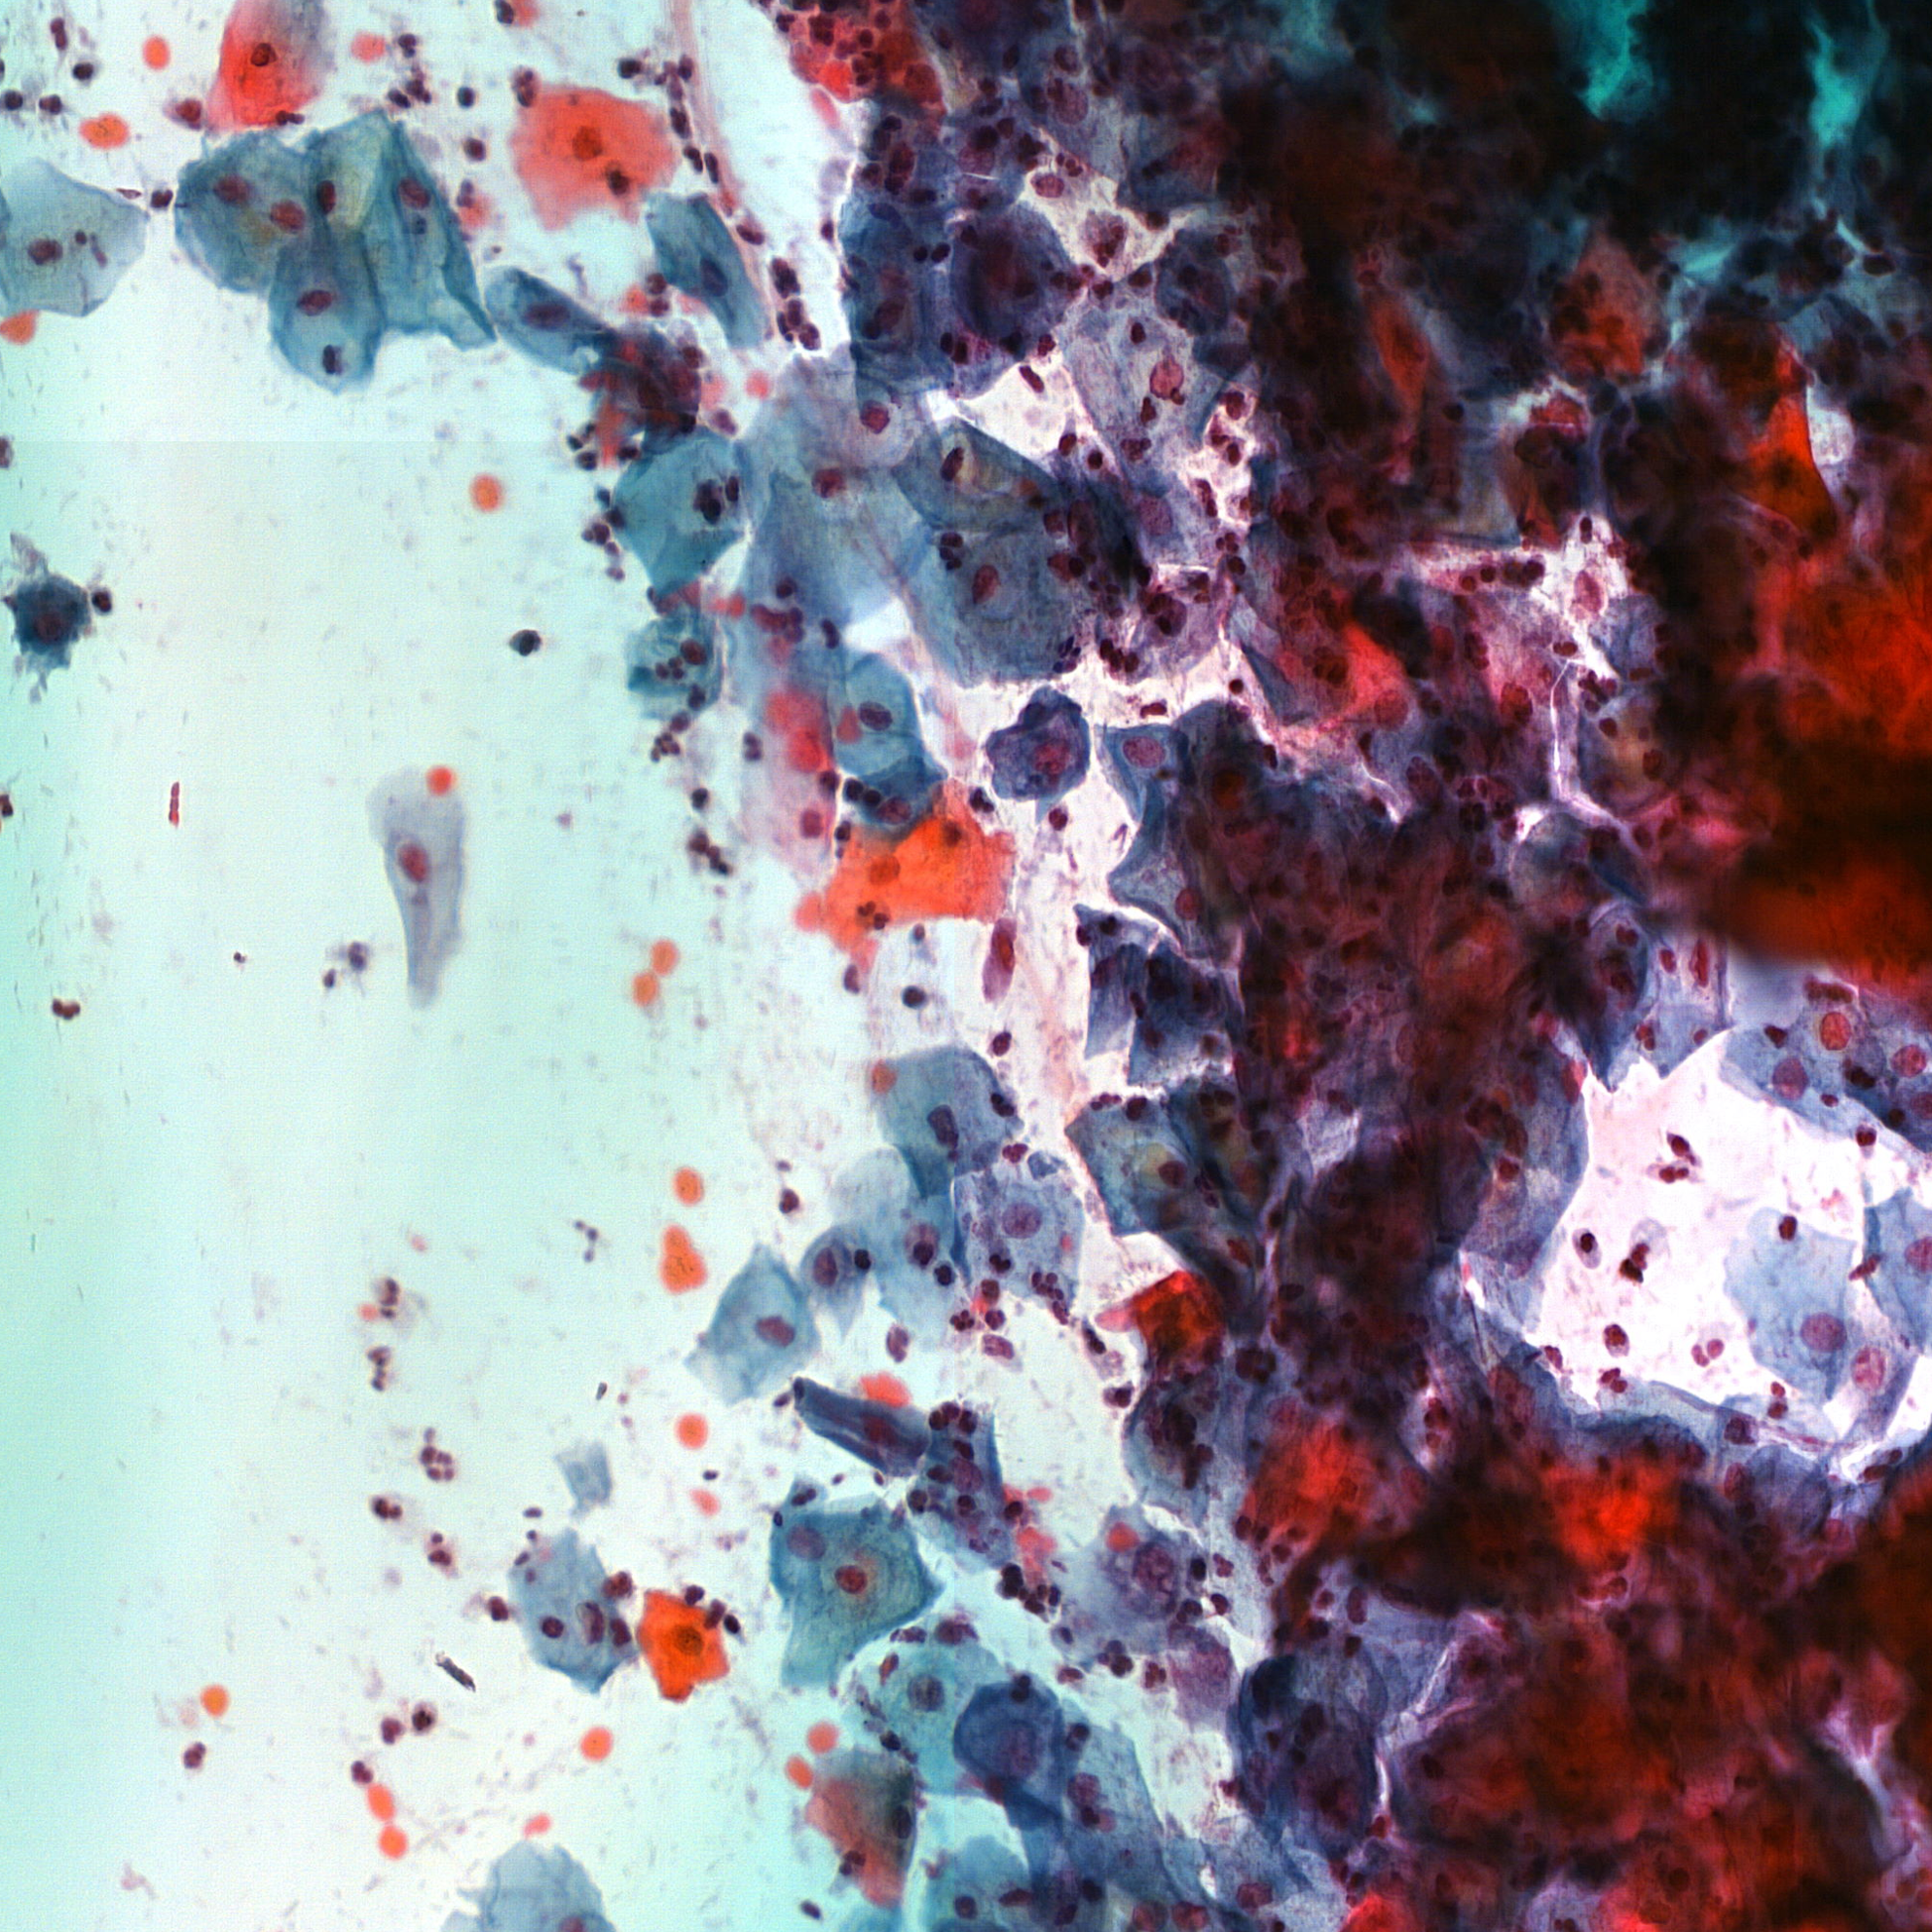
Digitized Pap smear, conventional preparation.
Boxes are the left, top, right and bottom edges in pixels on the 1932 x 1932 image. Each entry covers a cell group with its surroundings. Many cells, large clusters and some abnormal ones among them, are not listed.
Negative for intraepithelial lesion or malignancy (NILM) at left=295, top=698, right=552, bottom=1020
Abnormal epithelial cells at left=1640, top=1113, right=1932, bottom=1483
Negative for intraepithelial lesion or malignancy (NILM) at left=610, top=1171, right=907, bottom=1484
Negative for intraepithelial lesion or malignancy (NILM) at left=678, top=1403, right=1024, bottom=1776